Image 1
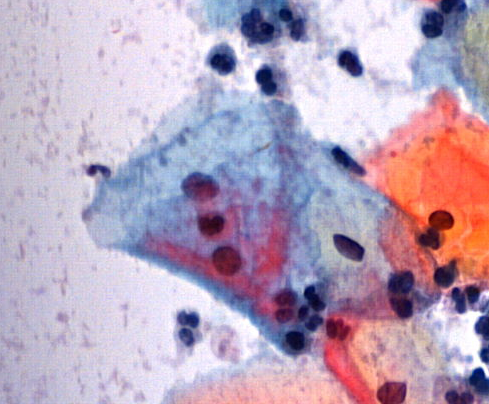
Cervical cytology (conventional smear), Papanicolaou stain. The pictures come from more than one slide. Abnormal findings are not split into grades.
Seen here: normal cells (NILM).
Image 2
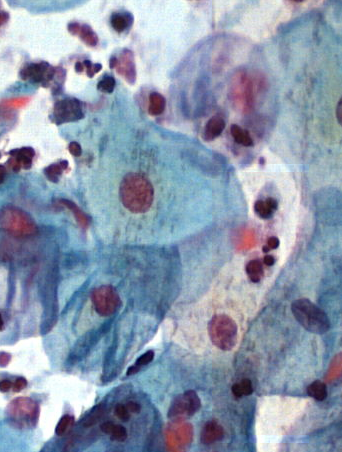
Seen here: normal cells (NILM).